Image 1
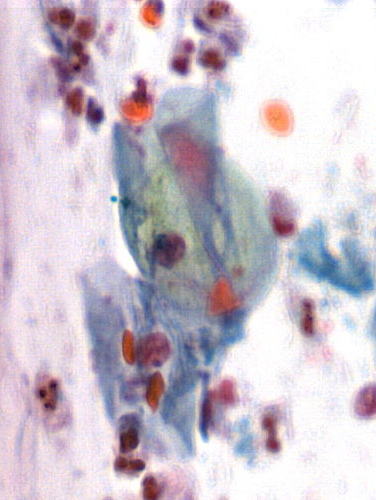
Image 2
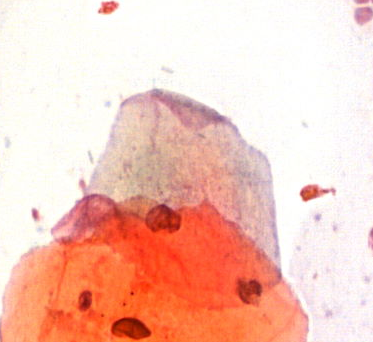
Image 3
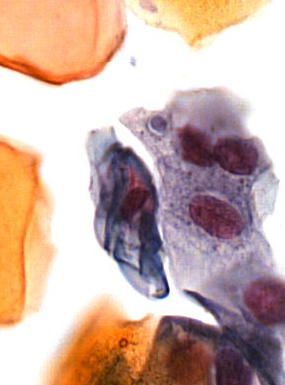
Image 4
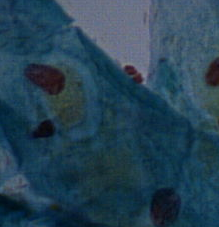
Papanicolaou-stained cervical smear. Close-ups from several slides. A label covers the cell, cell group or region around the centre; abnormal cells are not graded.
Image 1: unsuitable for assessment
Image 2: normal, NILM
Image 3: epithelial cell abnormality
Image 4: normal, NILM